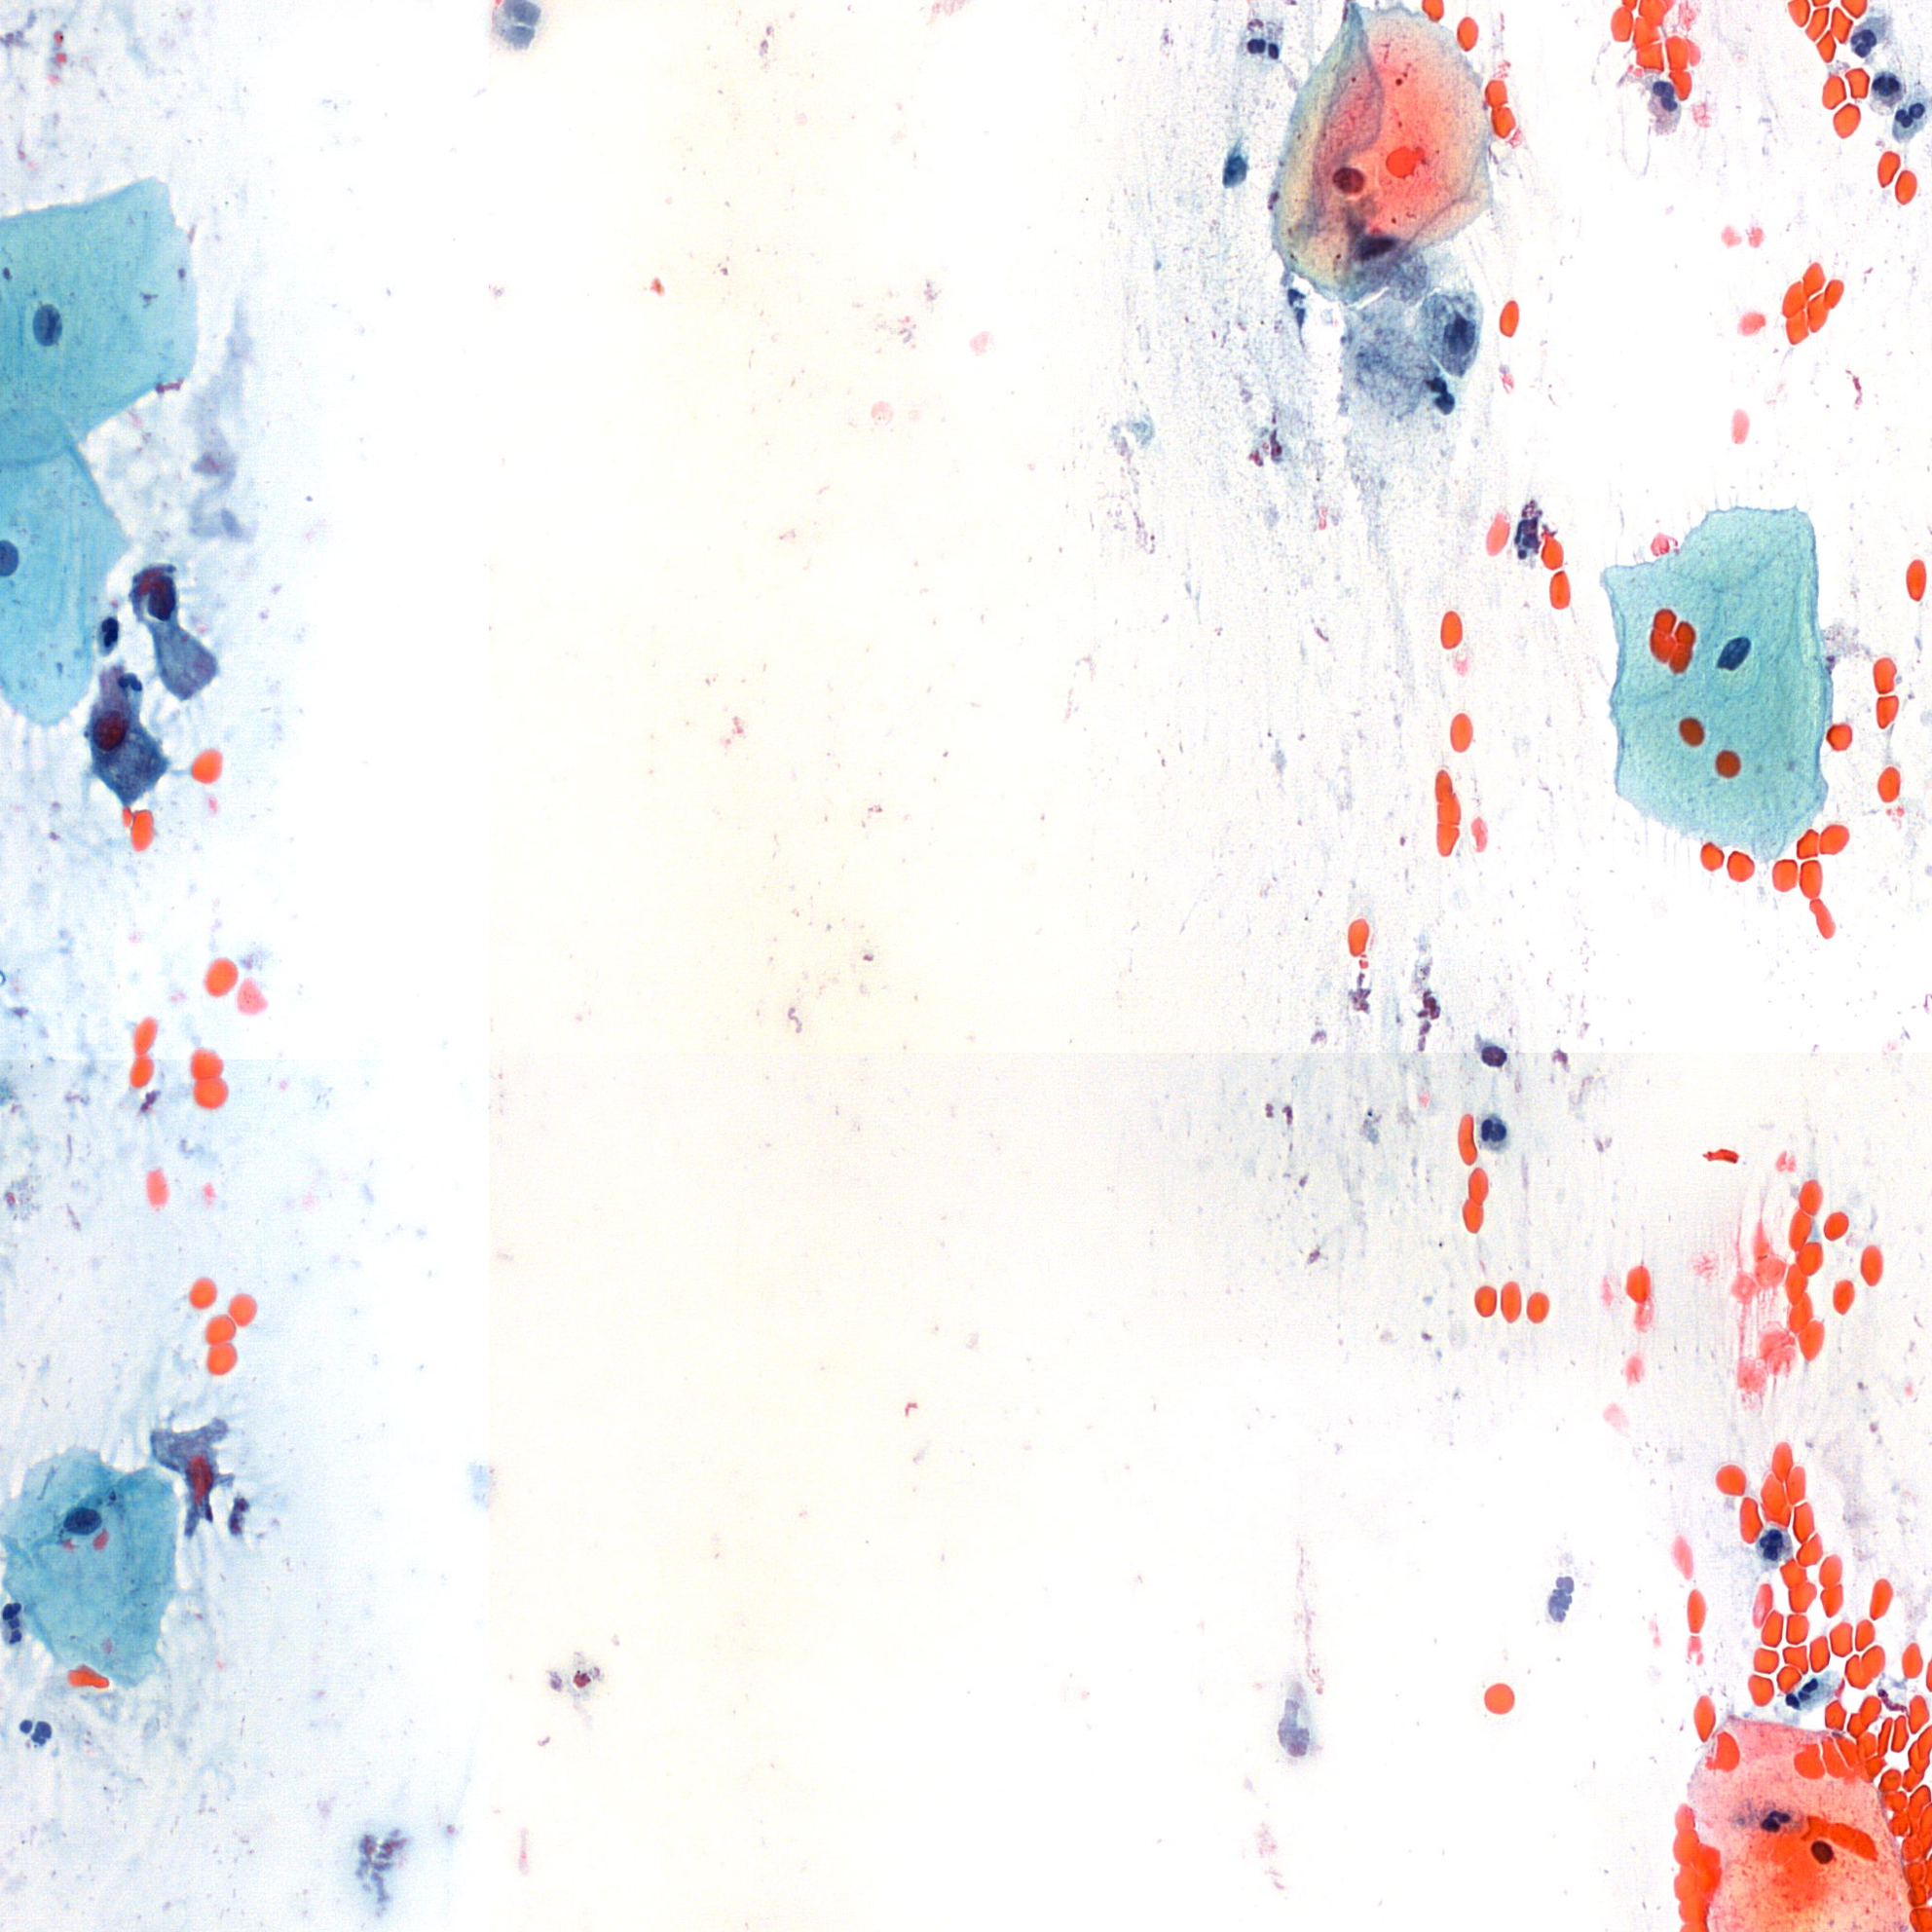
Conventional Pap smear, Papanicolaou stain, scanned with a 20x objective.
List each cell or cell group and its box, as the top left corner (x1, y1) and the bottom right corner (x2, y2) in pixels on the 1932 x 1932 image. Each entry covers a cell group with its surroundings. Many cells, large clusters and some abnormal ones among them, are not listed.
Abnormal cells (epithelial cell abnormality): x1=1255, y1=201, x2=1565, y2=502
No epithelial abnormality (NILM): x1=0, y1=1368, x2=265, y2=1758; x1=1573, y1=1601, x2=1931, y2=1932